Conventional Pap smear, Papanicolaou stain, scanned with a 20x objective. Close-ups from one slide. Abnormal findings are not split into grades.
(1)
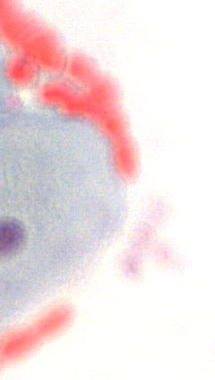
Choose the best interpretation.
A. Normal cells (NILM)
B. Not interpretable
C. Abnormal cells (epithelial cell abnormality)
B. Not interpretable
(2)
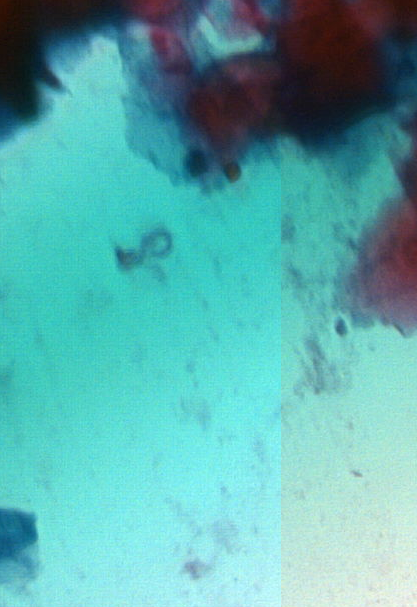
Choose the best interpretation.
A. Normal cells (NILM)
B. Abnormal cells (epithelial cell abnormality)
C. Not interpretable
C. Not interpretable
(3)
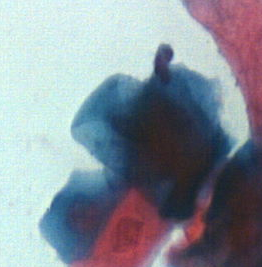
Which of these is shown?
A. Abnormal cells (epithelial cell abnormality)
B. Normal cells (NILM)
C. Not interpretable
C. Not interpretable